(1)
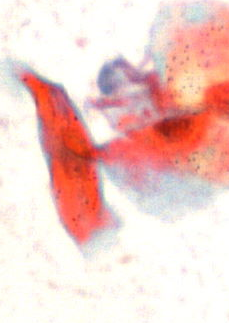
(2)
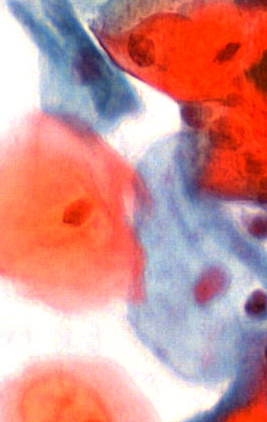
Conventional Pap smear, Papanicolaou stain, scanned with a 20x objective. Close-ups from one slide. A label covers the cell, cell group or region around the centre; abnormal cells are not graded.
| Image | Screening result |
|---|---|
| 1 | no epithelial abnormality (NILM) |
| 2 | no epithelial abnormality (NILM) |